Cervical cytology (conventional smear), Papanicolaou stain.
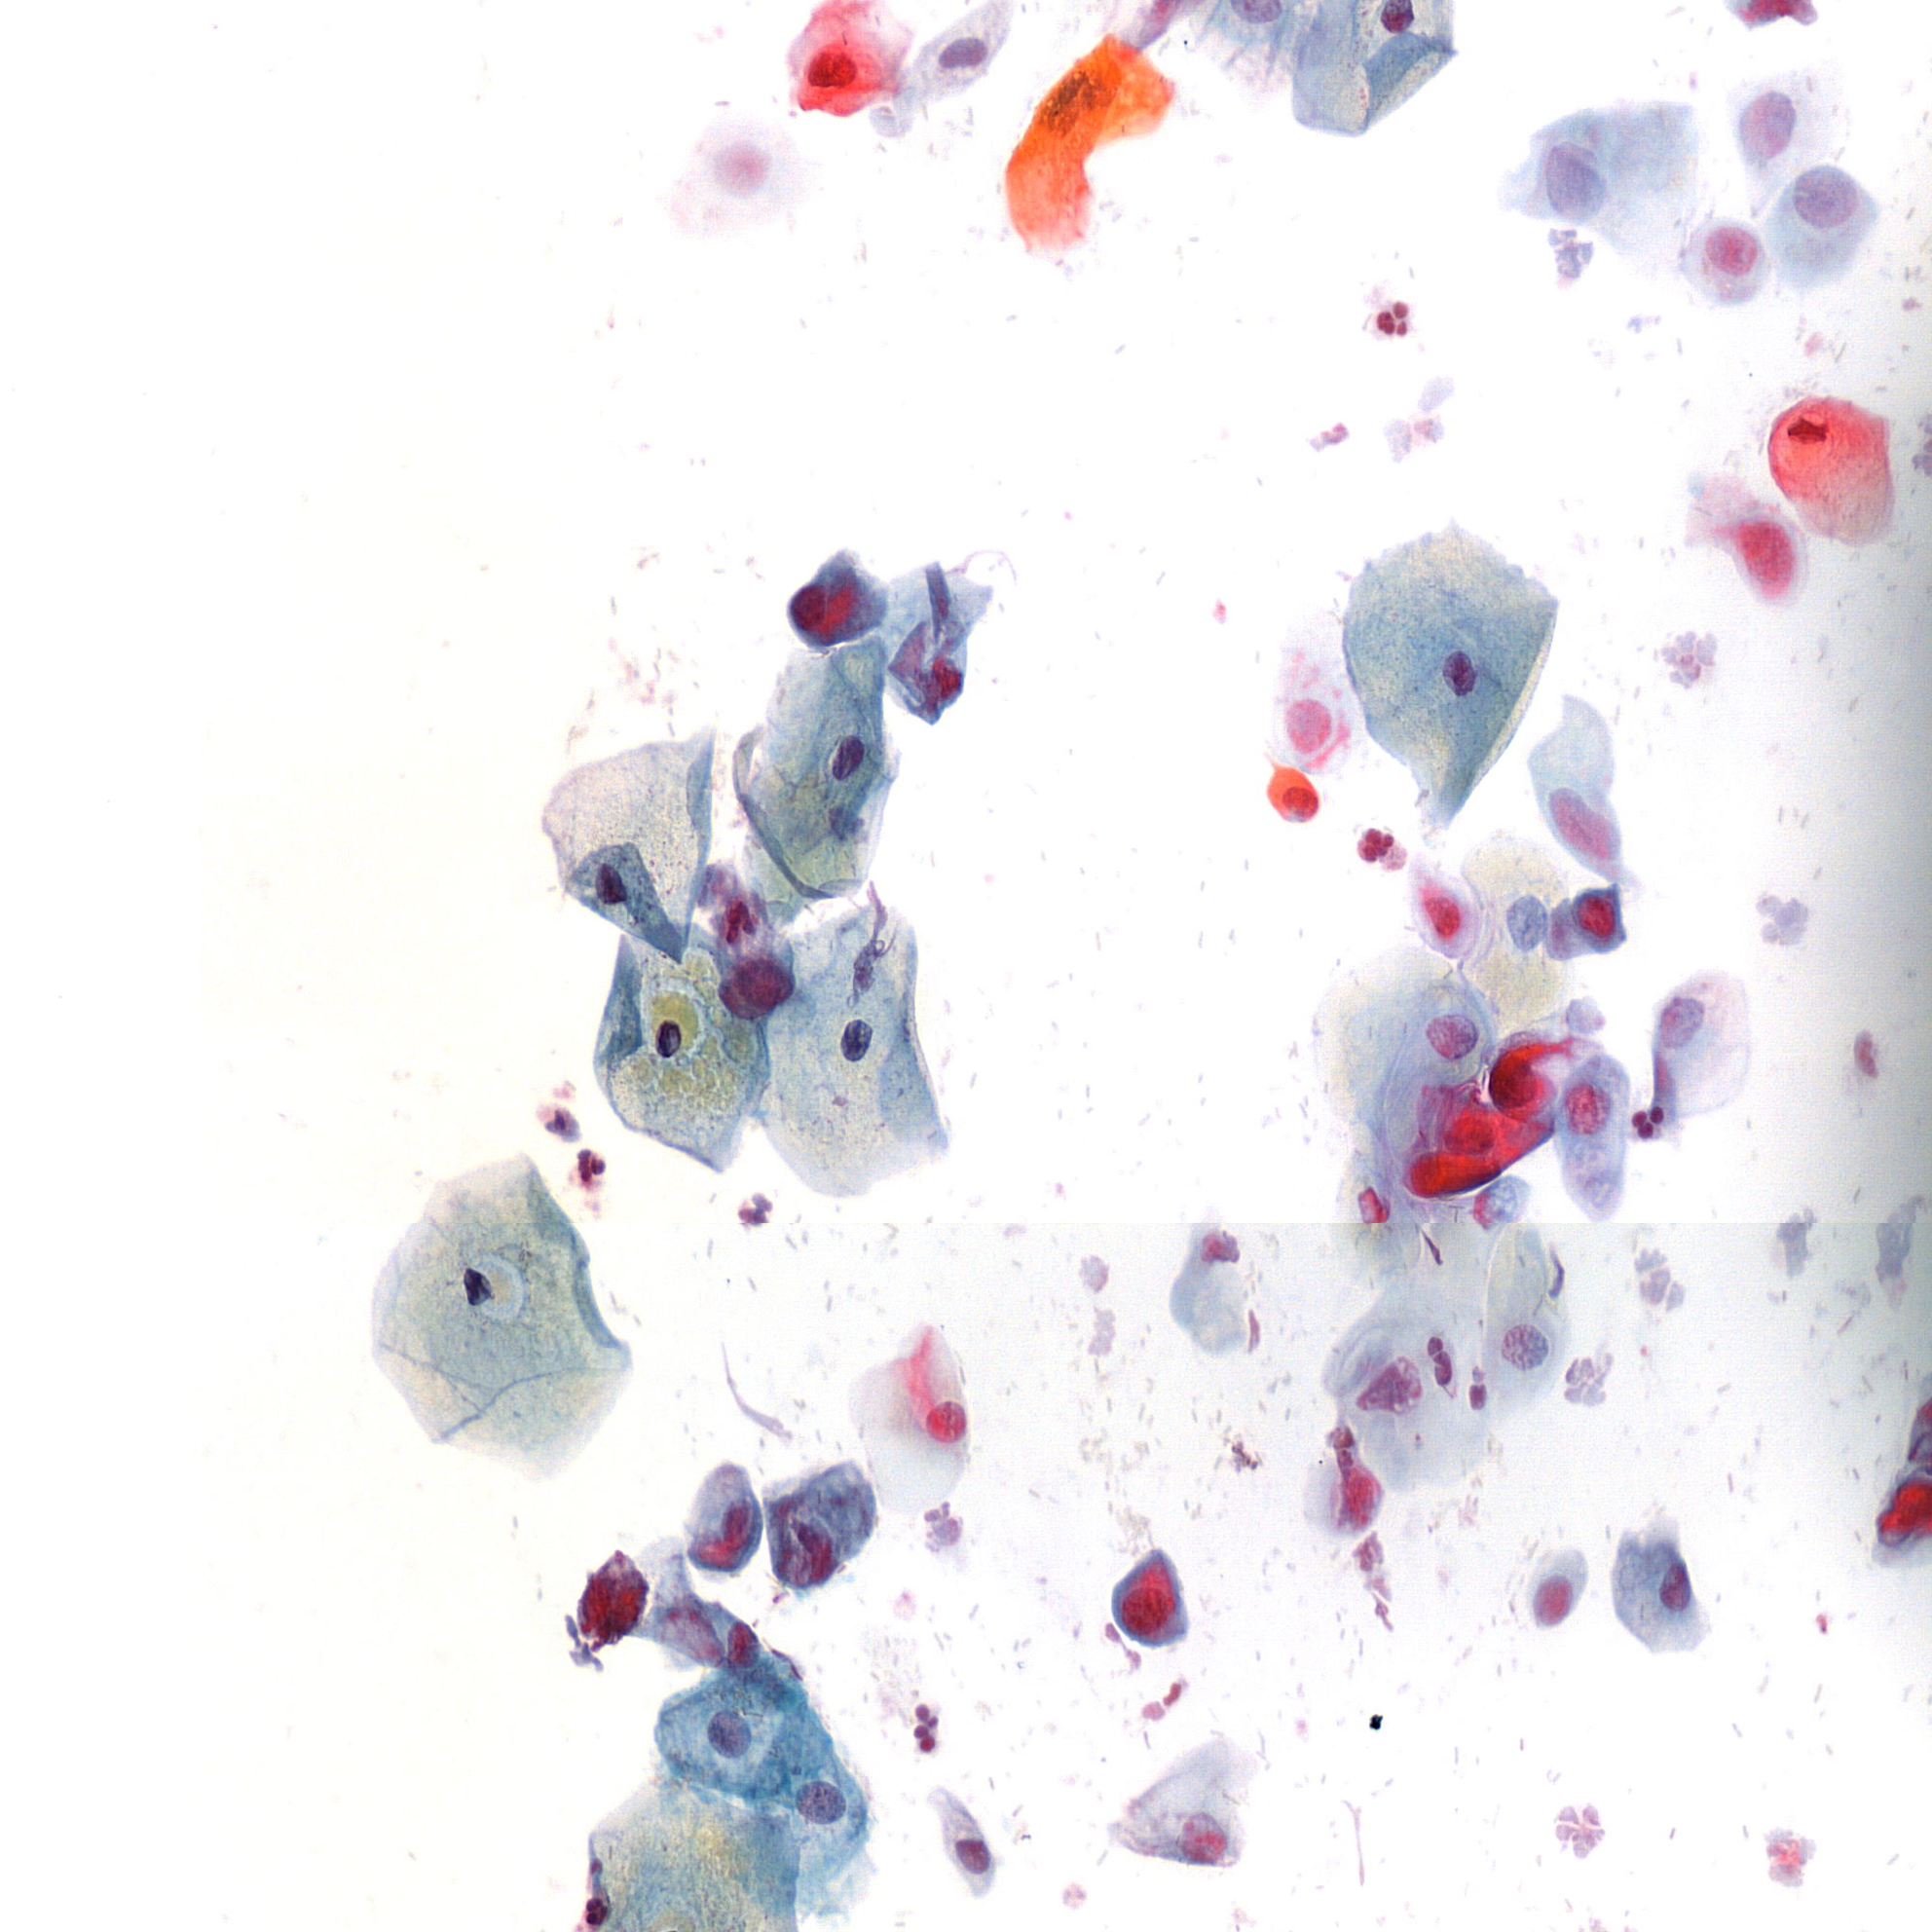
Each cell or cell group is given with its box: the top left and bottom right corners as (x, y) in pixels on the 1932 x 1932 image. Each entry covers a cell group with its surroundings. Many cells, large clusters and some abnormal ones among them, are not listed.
Abnormal epithelial cells: (696, 0), (1006, 209); (1485, 731), (1707, 951)
Not interpretable: (669, 705), (879, 932); (753, 1393), (959, 1622)